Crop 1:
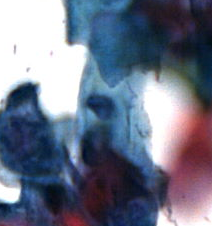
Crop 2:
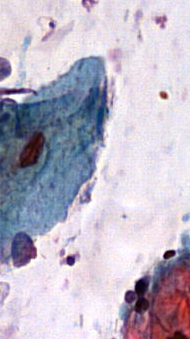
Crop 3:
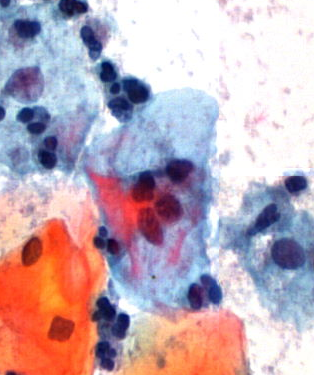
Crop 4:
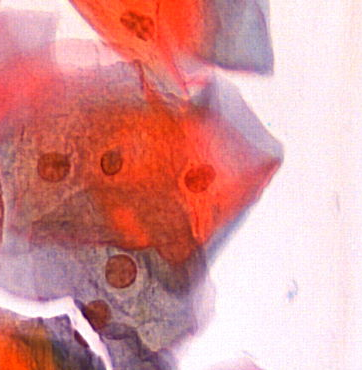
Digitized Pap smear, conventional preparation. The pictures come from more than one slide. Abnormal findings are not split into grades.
Crop 1: unsuitable for assessment
Crop 2: no epithelial abnormality (NILM)
Crop 3: no epithelial abnormality (NILM)
Crop 4: no epithelial abnormality (NILM)